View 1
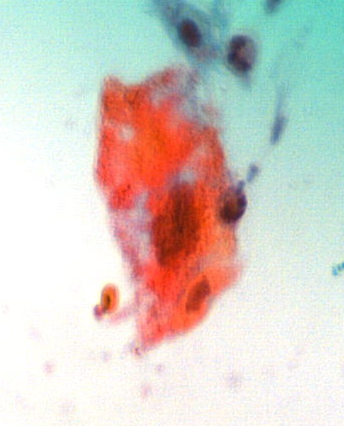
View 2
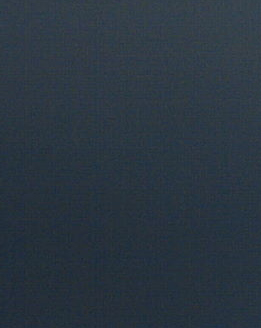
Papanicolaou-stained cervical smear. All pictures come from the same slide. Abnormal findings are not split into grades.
{"view_1": "not interpretable", "view_2": "not interpretable"}